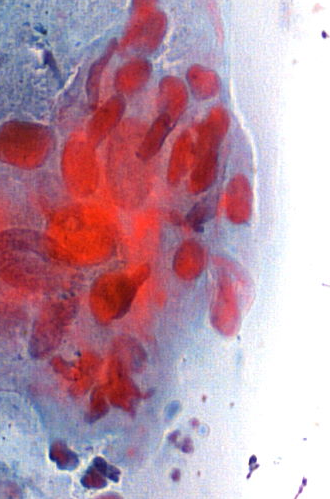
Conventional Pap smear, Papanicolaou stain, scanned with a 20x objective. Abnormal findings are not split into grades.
Read as abnormal epithelial cells.